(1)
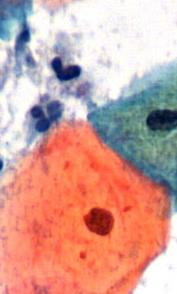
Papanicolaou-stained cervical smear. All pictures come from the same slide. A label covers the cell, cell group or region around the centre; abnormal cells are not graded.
Screening result: normal, NILM
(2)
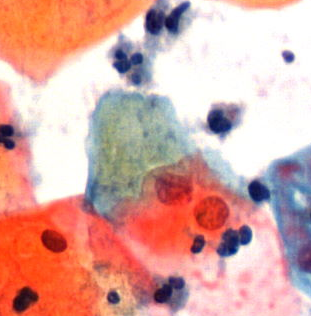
Screening result: normal, NILM